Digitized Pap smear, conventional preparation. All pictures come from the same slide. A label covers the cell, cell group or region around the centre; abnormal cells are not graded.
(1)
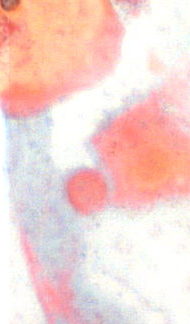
Classified as unsuitable for assessment.
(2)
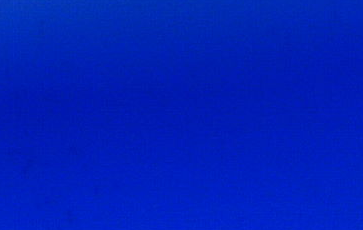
Unsuitable for assessment.
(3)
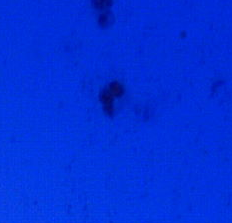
Read as unsuitable for assessment.
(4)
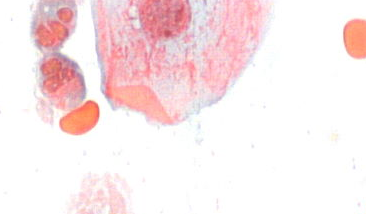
Read as unsuitable for assessment.
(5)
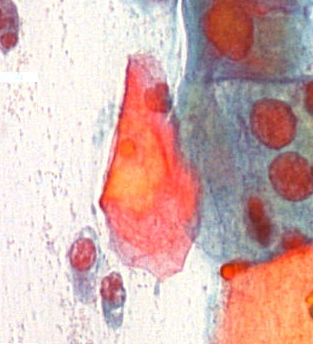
Read as epithelial cell abnormality.